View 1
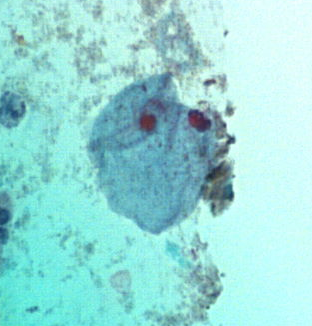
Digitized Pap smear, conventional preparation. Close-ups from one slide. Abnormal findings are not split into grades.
{"screening_result": "normal cells (NILM)"}
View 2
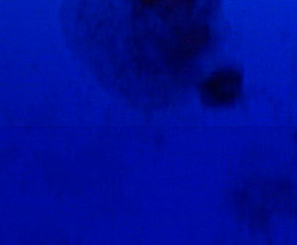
{"screening_result": "not interpretable"}
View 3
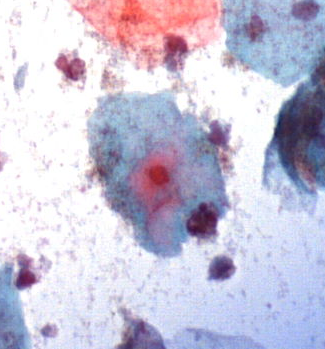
{"screening_result": "normal cells (NILM)"}
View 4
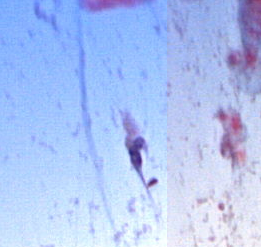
{"screening_result": "not interpretable"}